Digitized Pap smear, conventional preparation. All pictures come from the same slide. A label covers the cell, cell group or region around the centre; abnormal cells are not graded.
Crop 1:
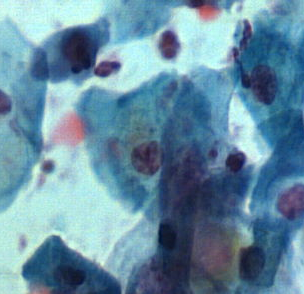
Interpretation: no epithelial abnormality (NILM).
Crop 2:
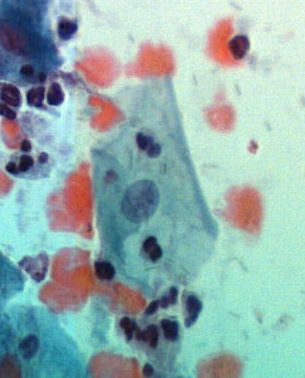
No epithelial abnormality (NILM).
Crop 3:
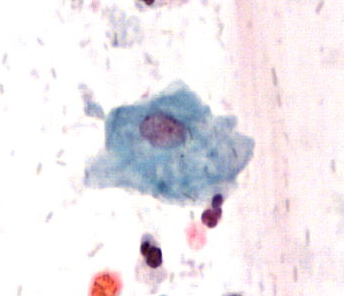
No epithelial abnormality (NILM).
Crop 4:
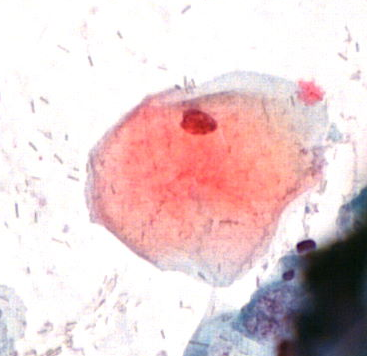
Read as no epithelial abnormality (NILM).
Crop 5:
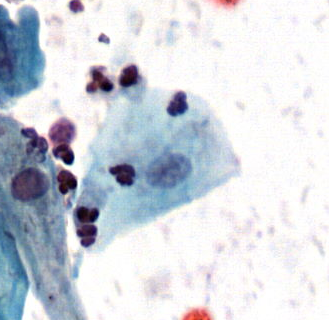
Interpretation: no epithelial abnormality (NILM).